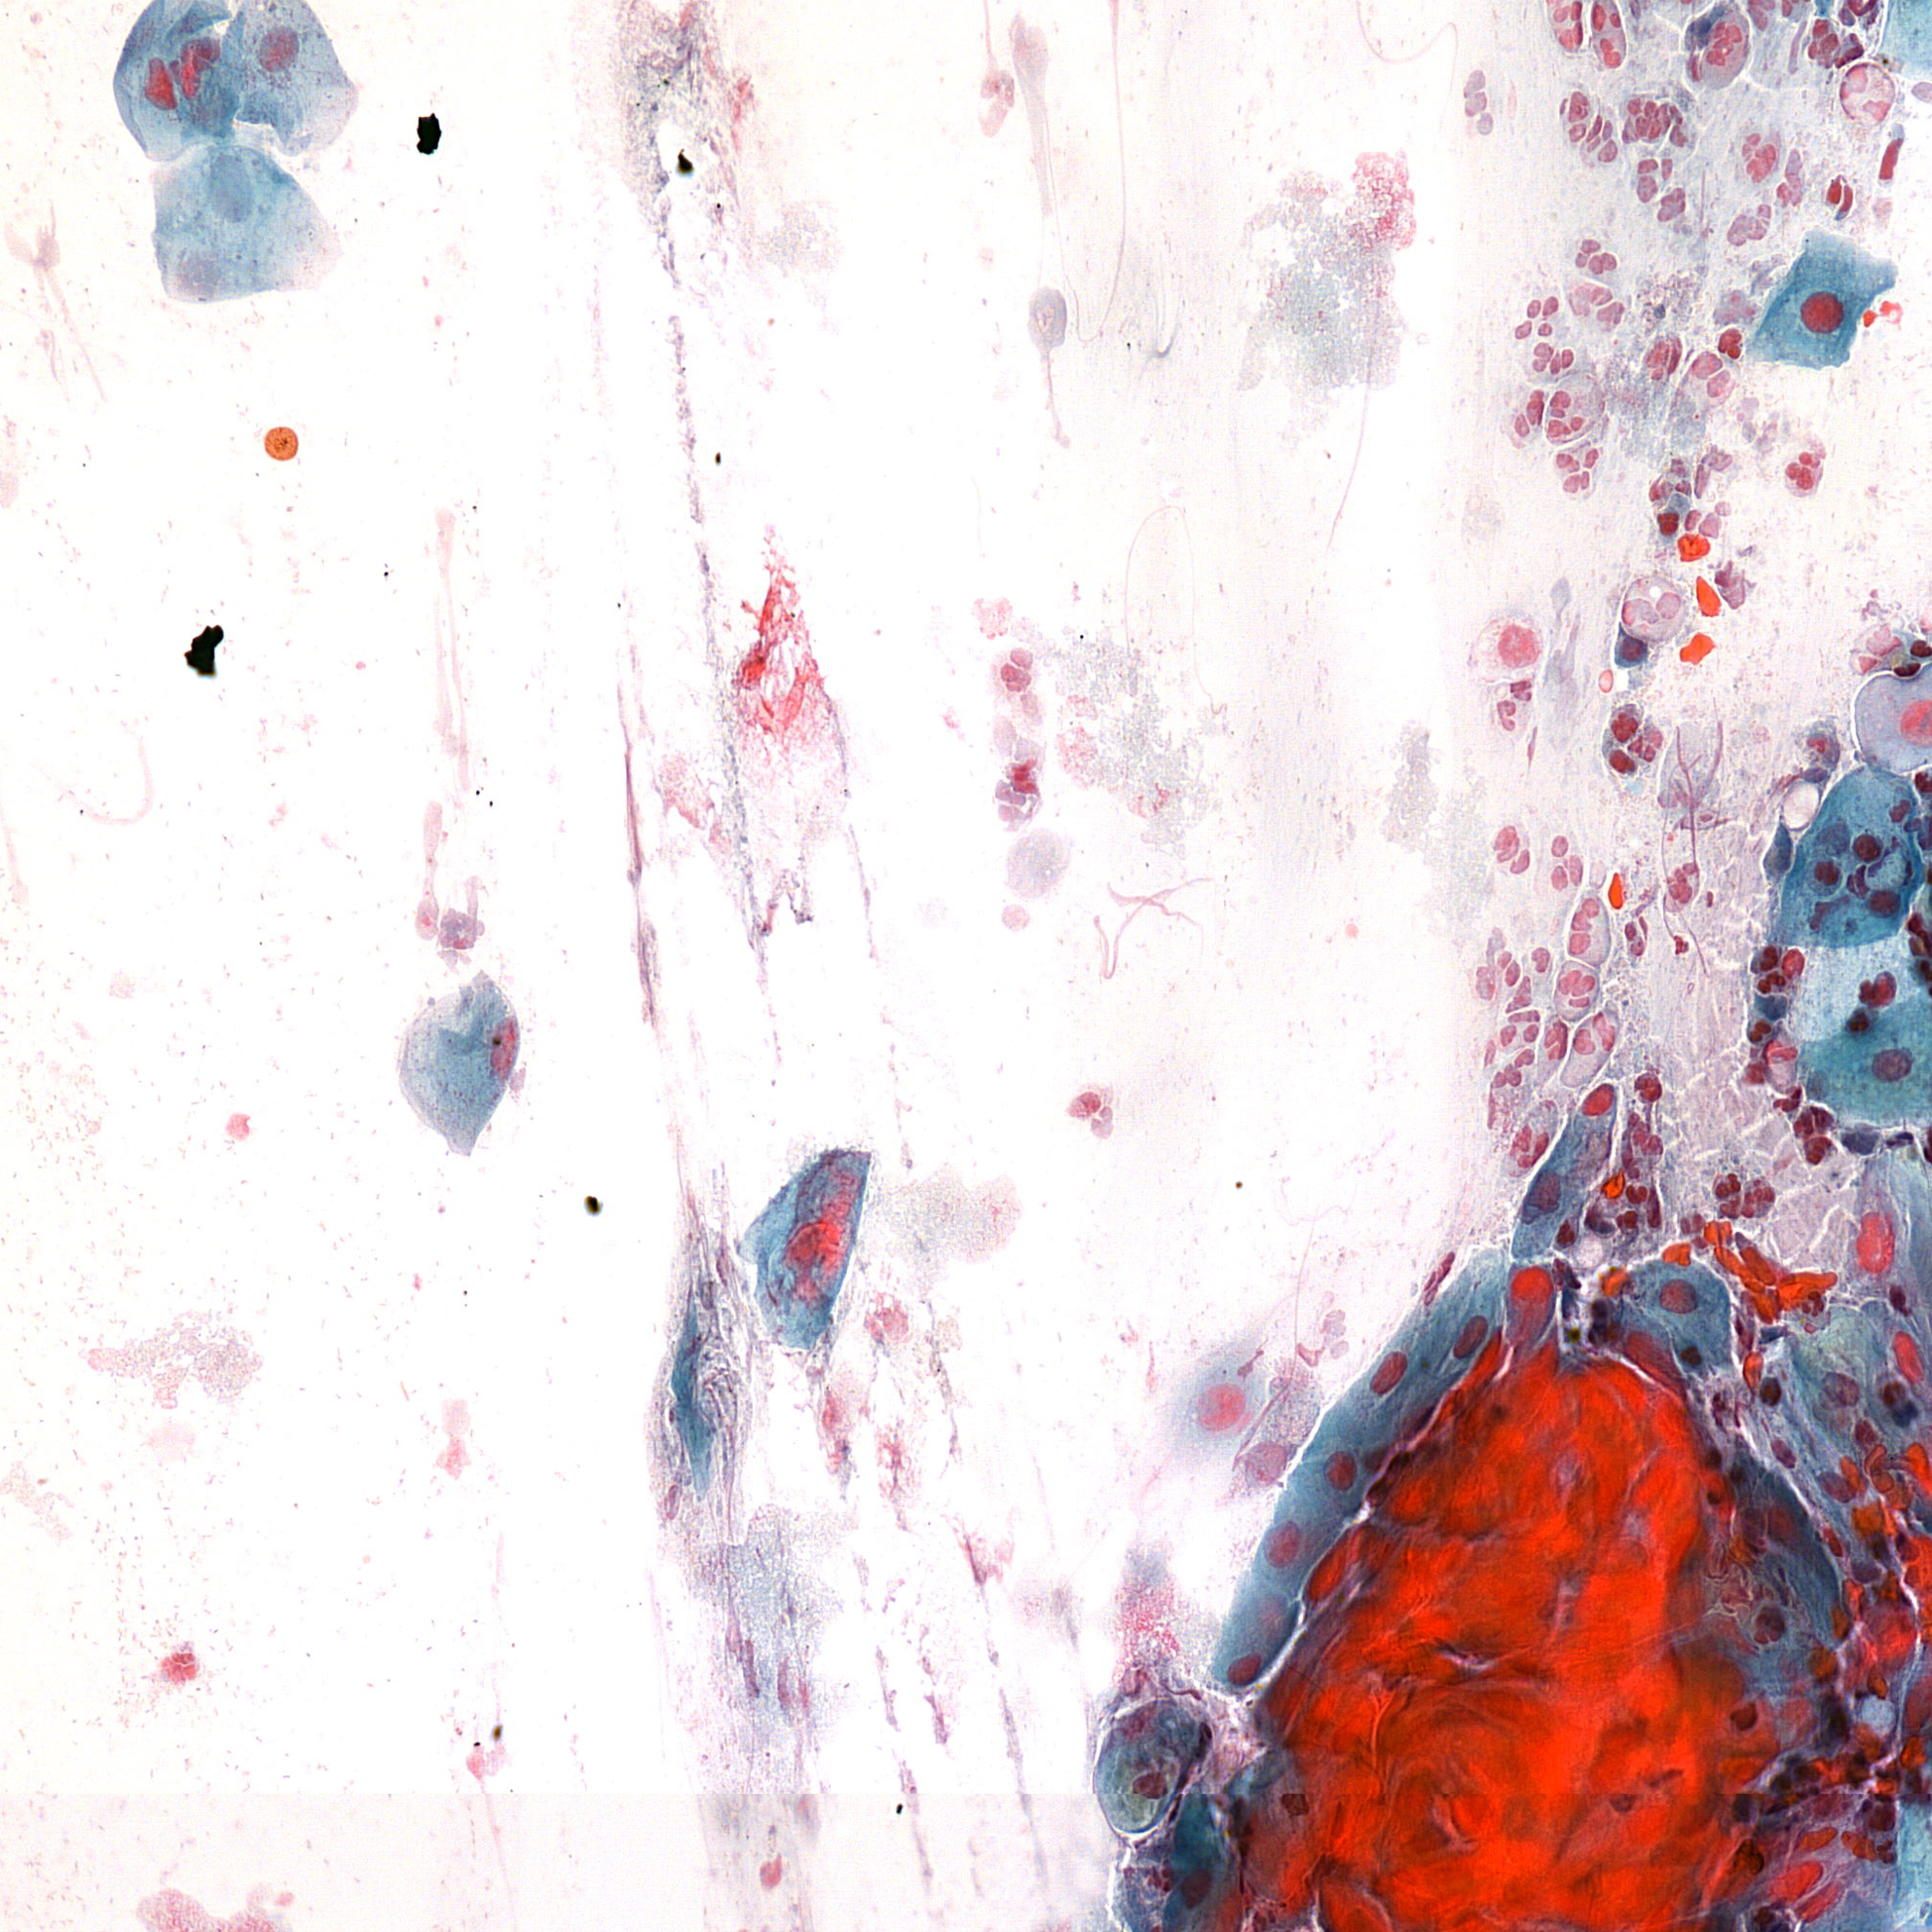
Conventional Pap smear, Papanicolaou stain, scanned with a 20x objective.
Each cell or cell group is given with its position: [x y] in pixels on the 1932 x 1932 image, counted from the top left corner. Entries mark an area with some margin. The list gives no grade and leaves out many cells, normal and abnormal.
No epithelial abnormality (NILM) at [1871 1061]